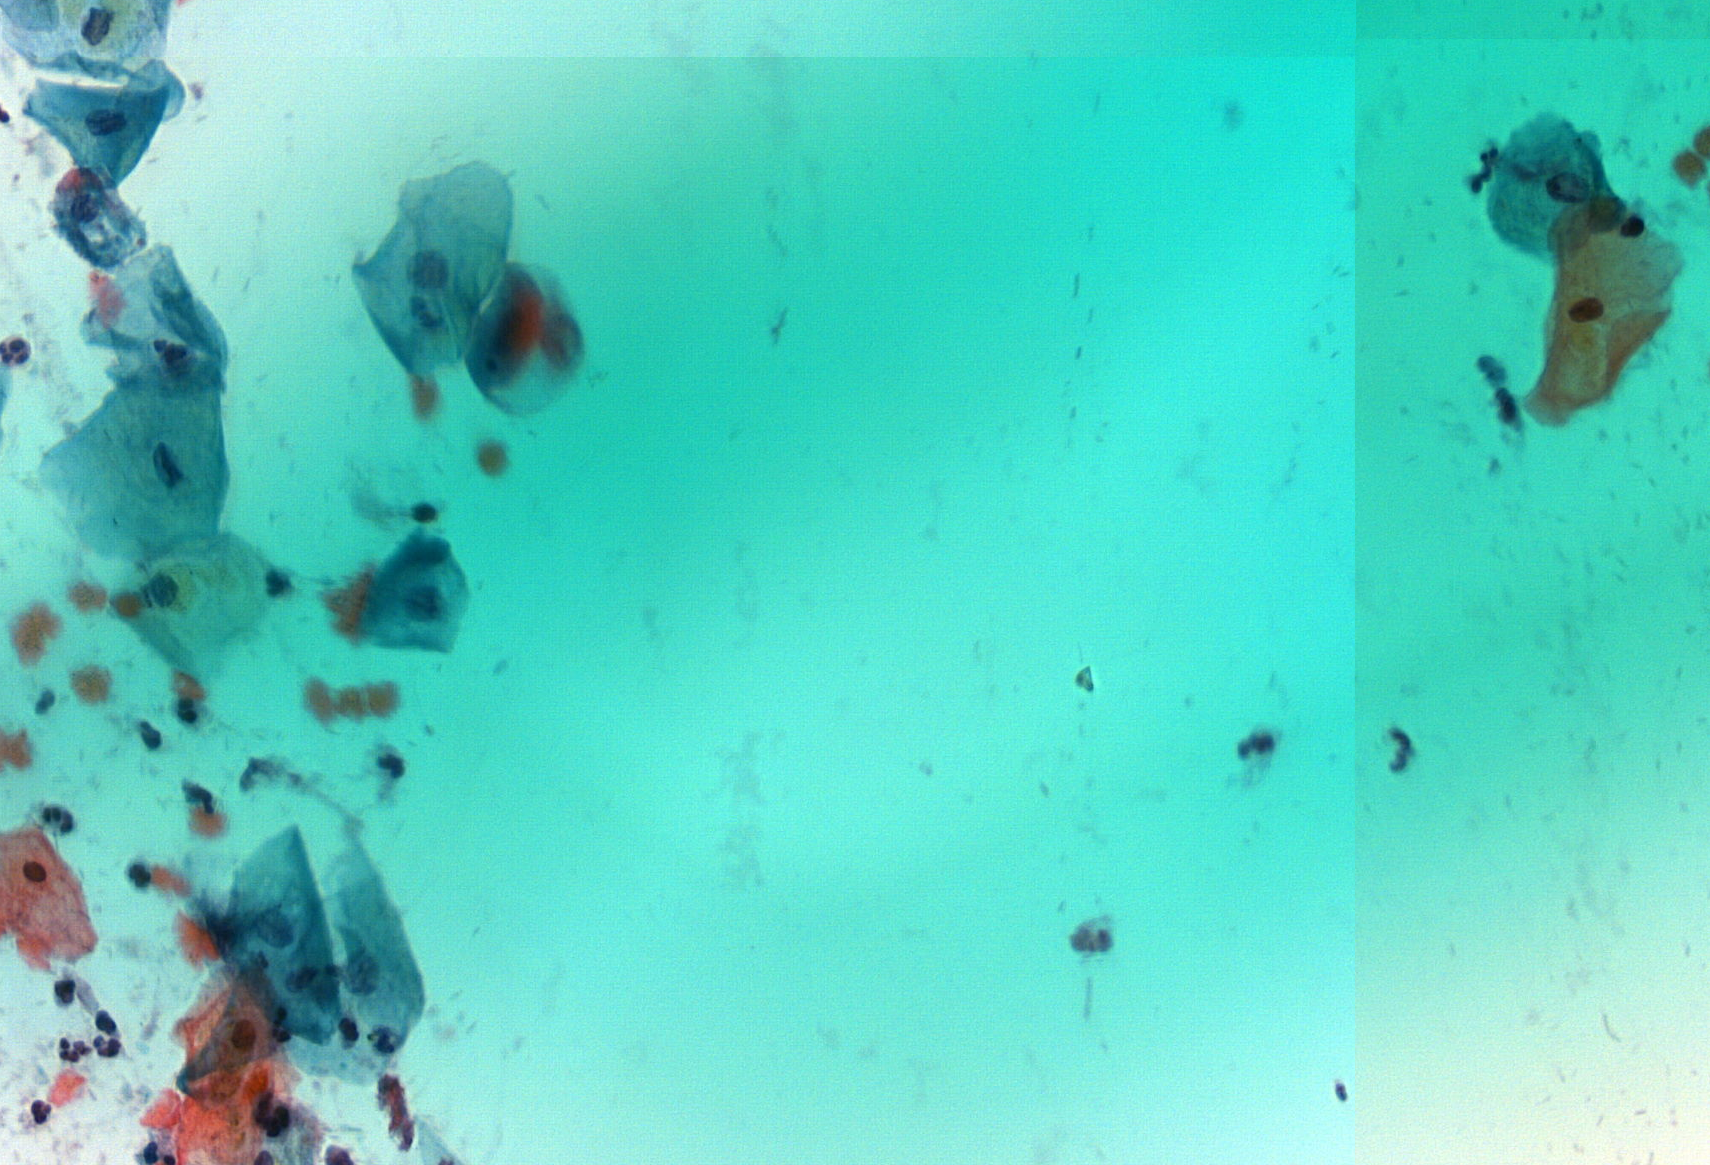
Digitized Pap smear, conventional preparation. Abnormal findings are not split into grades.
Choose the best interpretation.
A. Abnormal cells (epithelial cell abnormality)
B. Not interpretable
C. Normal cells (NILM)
C. Normal cells (NILM)